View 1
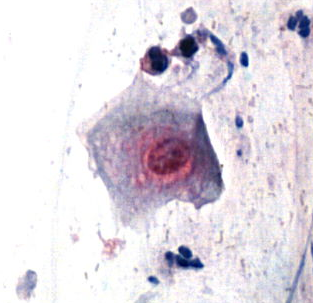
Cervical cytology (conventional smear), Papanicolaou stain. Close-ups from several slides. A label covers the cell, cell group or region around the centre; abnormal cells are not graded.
{"screening_result": "normal cells (NILM)"}
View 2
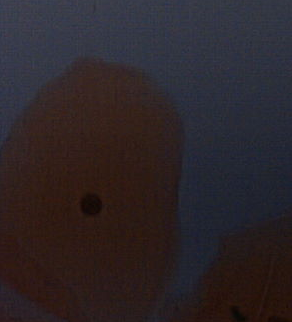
{"screening_result": "normal cells (NILM)"}
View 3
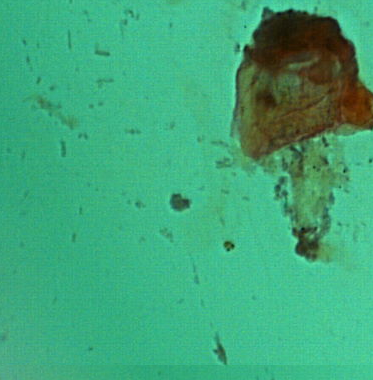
{"screening_result": "not interpretable"}
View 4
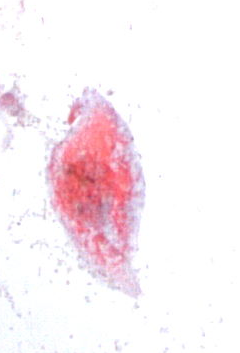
{"screening_result": "not interpretable"}
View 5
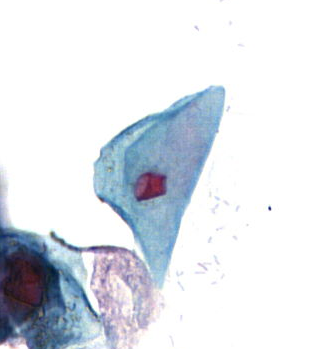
{"screening_result": "not interpretable"}
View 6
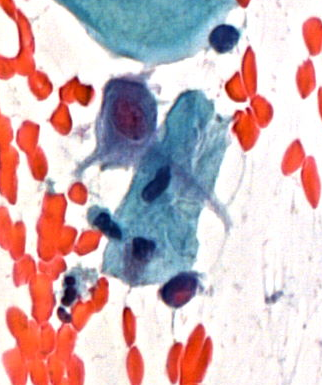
{"screening_result": "normal cells (NILM)"}